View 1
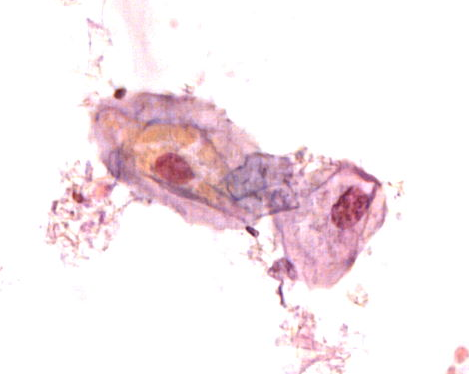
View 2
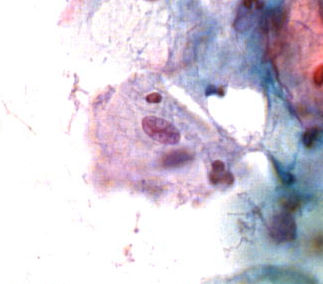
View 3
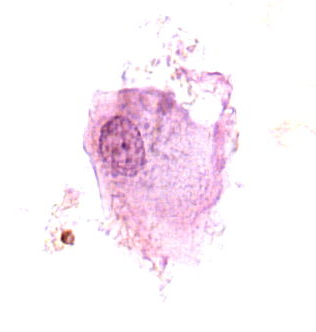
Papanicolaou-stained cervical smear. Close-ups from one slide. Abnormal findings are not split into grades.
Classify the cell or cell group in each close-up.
View 1: abnormal cells (epithelial cell abnormality)
View 2: negative for intraepithelial lesion or malignancy (NILM)
View 3: abnormal cells (epithelial cell abnormality)